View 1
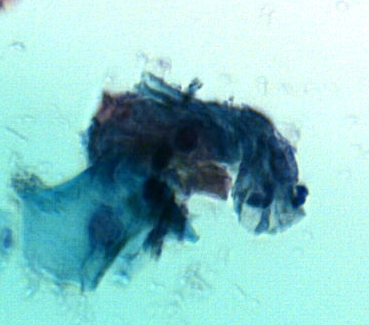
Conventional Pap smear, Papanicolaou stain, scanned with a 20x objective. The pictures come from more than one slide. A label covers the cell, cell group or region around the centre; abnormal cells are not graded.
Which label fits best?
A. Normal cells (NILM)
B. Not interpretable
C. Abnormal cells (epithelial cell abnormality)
B. Not interpretable
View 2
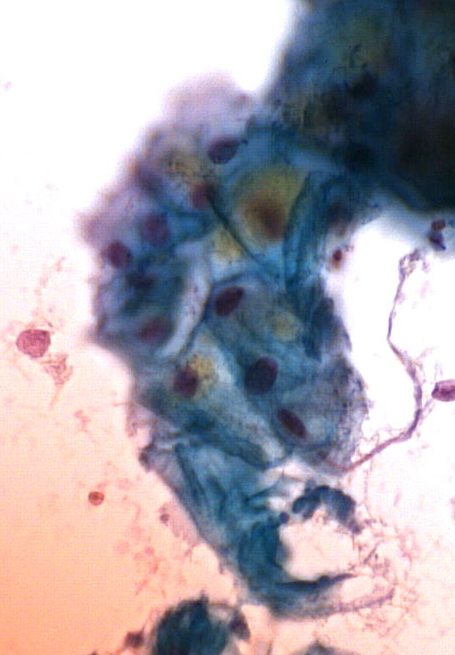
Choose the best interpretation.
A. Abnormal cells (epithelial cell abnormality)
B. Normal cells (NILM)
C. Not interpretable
B. Normal cells (NILM)
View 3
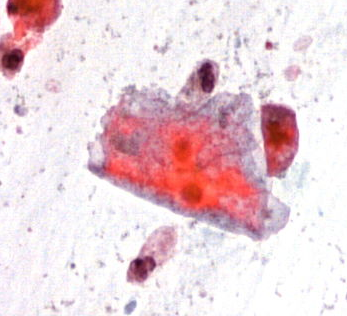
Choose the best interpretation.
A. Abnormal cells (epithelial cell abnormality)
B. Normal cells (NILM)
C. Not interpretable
C. Not interpretable